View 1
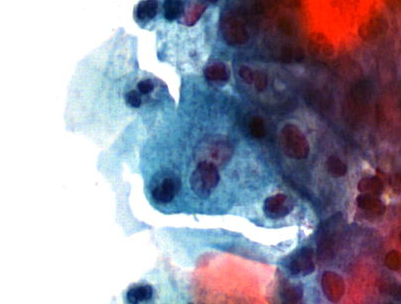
Cervical cytology (conventional smear), Papanicolaou stain.
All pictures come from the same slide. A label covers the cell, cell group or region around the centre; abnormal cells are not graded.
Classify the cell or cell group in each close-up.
Interpretation: abnormal cells (epithelial cell abnormality).
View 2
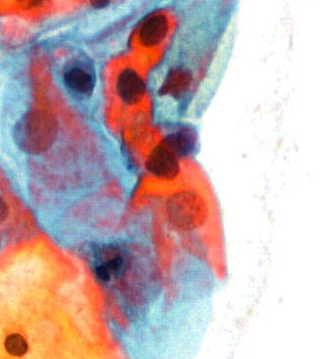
Seen here: normal cells (NILM).
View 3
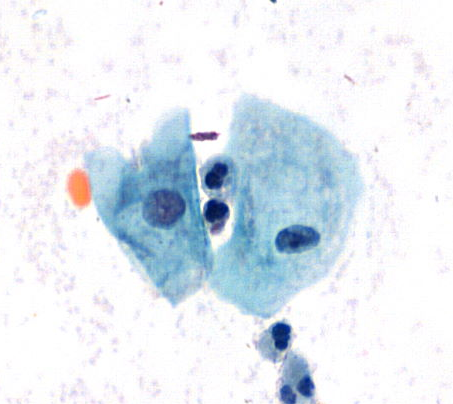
Read as normal cells (NILM).
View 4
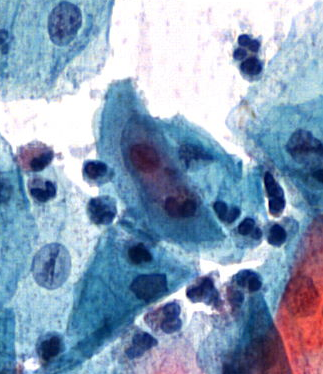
Read as normal cells (NILM).
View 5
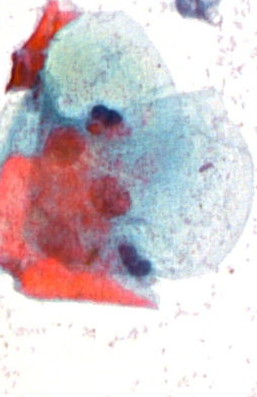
Classified as normal cells (NILM).
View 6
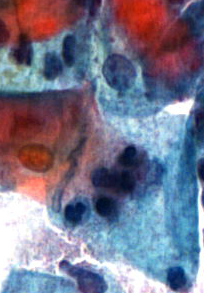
Normal cells (NILM).
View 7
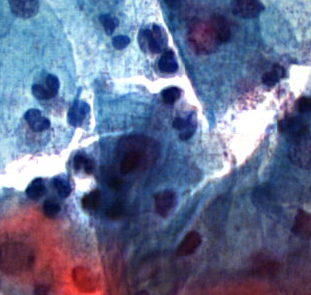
Interpretation: normal cells (NILM).
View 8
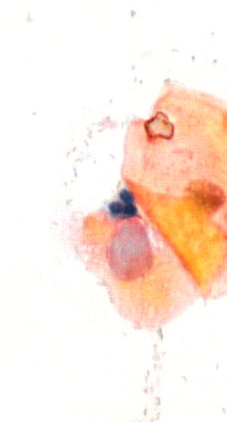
Classified as abnormal cells (epithelial cell abnormality).